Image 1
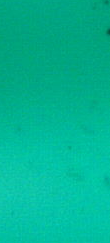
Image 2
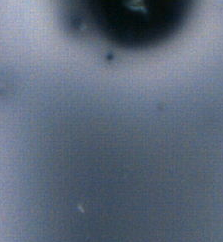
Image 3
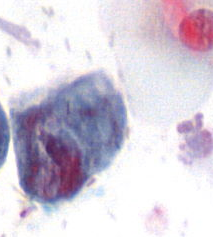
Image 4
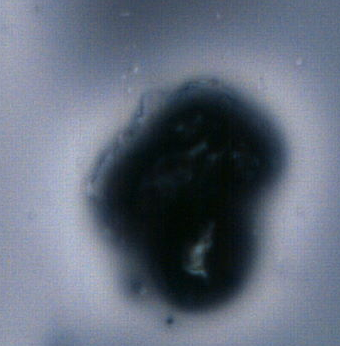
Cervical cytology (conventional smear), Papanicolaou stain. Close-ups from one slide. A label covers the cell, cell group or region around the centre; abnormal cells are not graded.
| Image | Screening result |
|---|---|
| 1 | not suitable for evaluation |
| 2 | not suitable for evaluation |
| 3 | not suitable for evaluation |
| 4 | not suitable for evaluation |